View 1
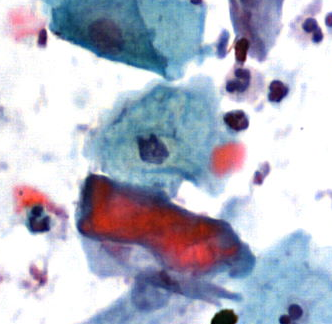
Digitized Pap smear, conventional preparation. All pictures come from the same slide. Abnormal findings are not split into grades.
{"screening_result": "normal cells (NILM)"}
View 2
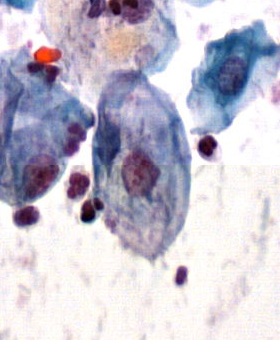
{"screening_result": "abnormal cells (epithelial cell abnormality)"}
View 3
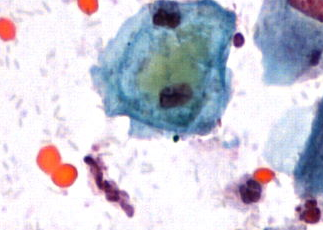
{"screening_result": "normal cells (NILM)"}
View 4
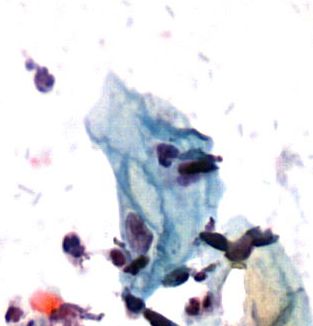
{"screening_result": "normal cells (NILM)"}
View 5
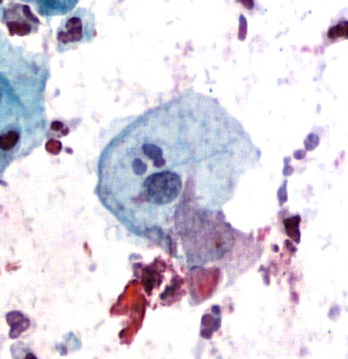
{"screening_result": "normal cells (NILM)"}
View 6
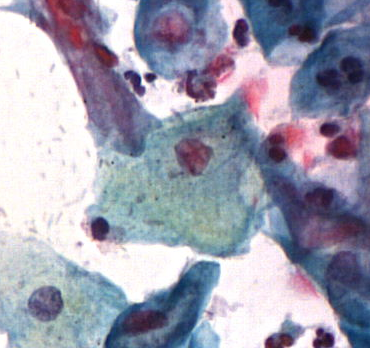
{"screening_result": "abnormal cells (epithelial cell abnormality)"}